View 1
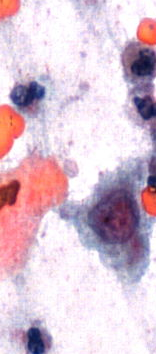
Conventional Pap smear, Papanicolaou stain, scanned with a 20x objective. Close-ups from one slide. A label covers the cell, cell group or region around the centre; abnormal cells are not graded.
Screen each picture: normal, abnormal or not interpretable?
Epithelial cell abnormality.
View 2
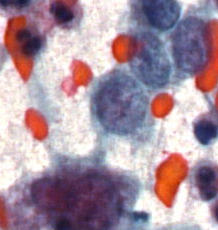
Epithelial cell abnormality.
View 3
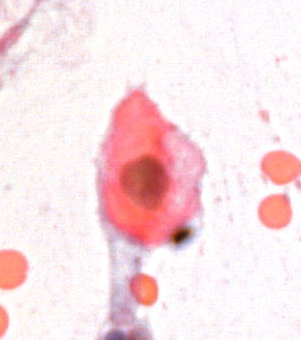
Seen here: epithelial cell abnormality.
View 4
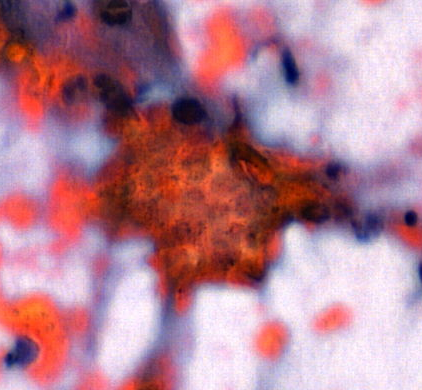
Classified as epithelial cell abnormality.
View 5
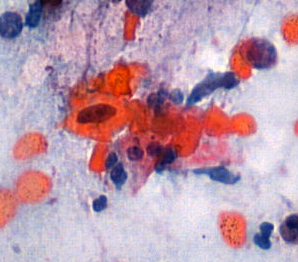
Read as epithelial cell abnormality.
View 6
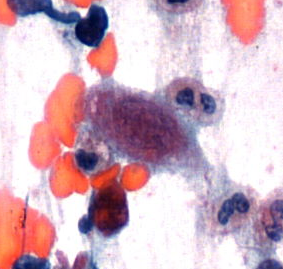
Interpretation: epithelial cell abnormality.